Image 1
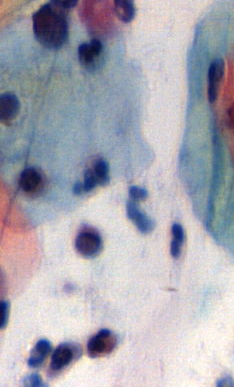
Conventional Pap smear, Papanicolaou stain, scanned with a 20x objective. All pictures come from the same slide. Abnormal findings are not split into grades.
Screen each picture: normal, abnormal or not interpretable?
Classified as normal, NILM.
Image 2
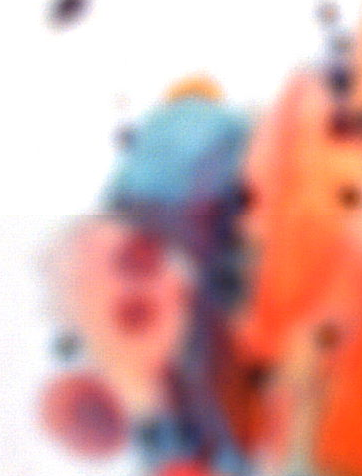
Seen here: not suitable for evaluation.
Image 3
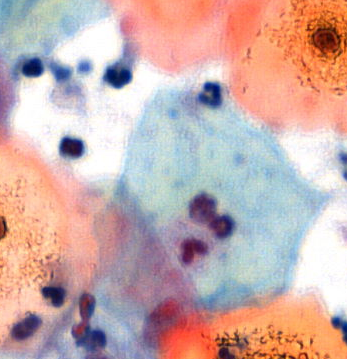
Classified as not suitable for evaluation.
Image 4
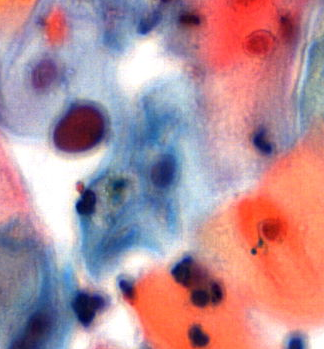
Not suitable for evaluation.
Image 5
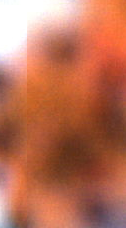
Interpretation: not suitable for evaluation.
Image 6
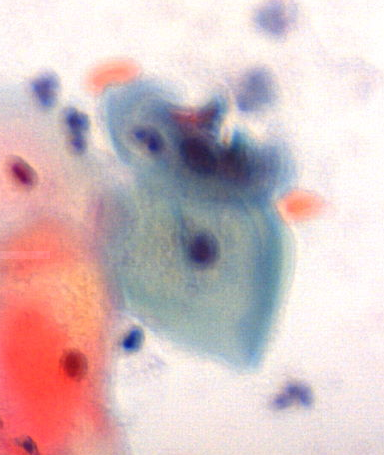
Not suitable for evaluation.
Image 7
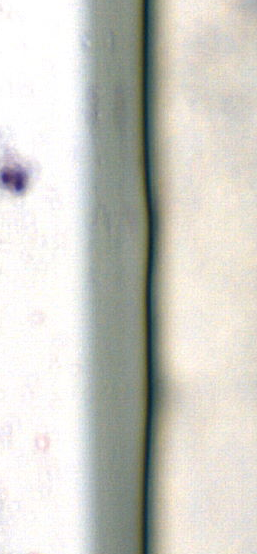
Seen here: not suitable for evaluation.
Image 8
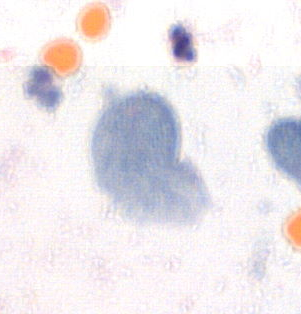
Read as not suitable for evaluation.